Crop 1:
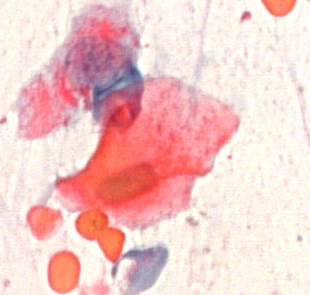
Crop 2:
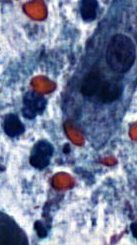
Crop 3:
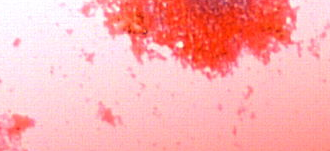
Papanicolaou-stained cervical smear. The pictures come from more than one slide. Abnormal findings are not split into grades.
Crop 1: epithelial cell abnormality
Crop 2: not interpretable
Crop 3: not interpretable